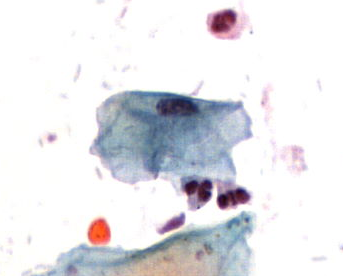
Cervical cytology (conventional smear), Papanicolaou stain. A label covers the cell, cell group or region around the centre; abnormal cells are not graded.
Interpretation: normal, NILM.